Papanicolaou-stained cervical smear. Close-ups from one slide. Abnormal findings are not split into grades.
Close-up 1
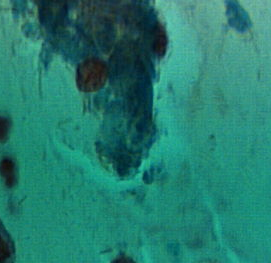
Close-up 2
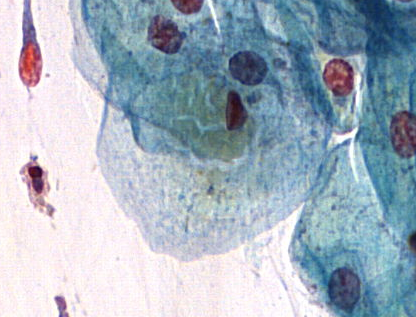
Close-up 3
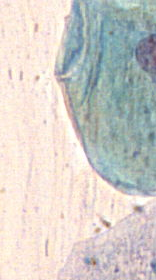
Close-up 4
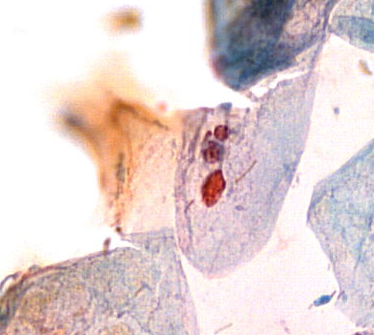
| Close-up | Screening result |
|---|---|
| 1 | not suitable for evaluation |
| 2 | no epithelial abnormality (NILM) |
| 3 | no epithelial abnormality (NILM) |
| 4 | no epithelial abnormality (NILM) |